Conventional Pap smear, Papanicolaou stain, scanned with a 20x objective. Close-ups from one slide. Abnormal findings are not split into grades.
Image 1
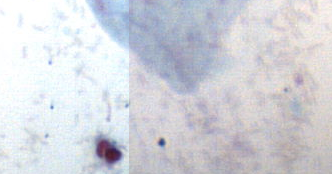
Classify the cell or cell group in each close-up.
Read as not suitable for evaluation.
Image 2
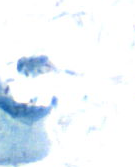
Classified as not suitable for evaluation.
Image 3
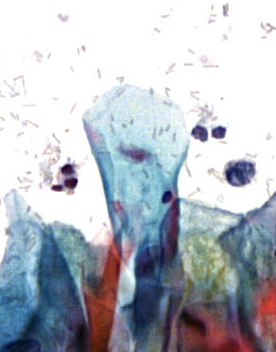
Read as not suitable for evaluation.